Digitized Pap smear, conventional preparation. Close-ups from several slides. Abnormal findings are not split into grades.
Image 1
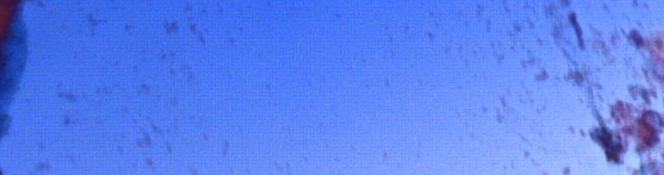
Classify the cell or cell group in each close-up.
Read as not interpretable.
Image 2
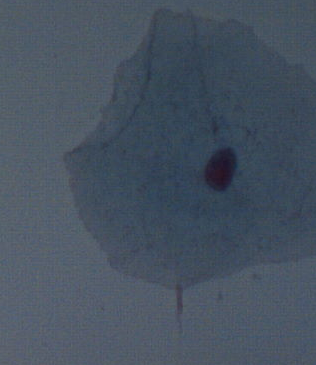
Not interpretable.
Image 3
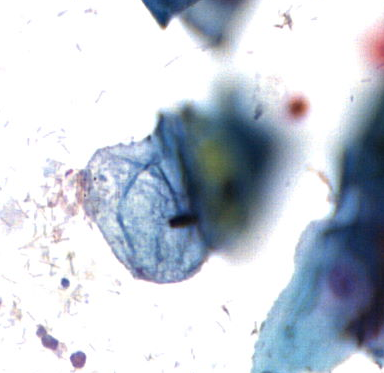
Interpretation: not interpretable.
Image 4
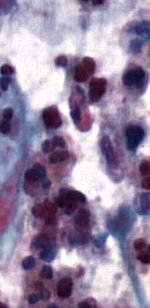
Classified as not interpretable.